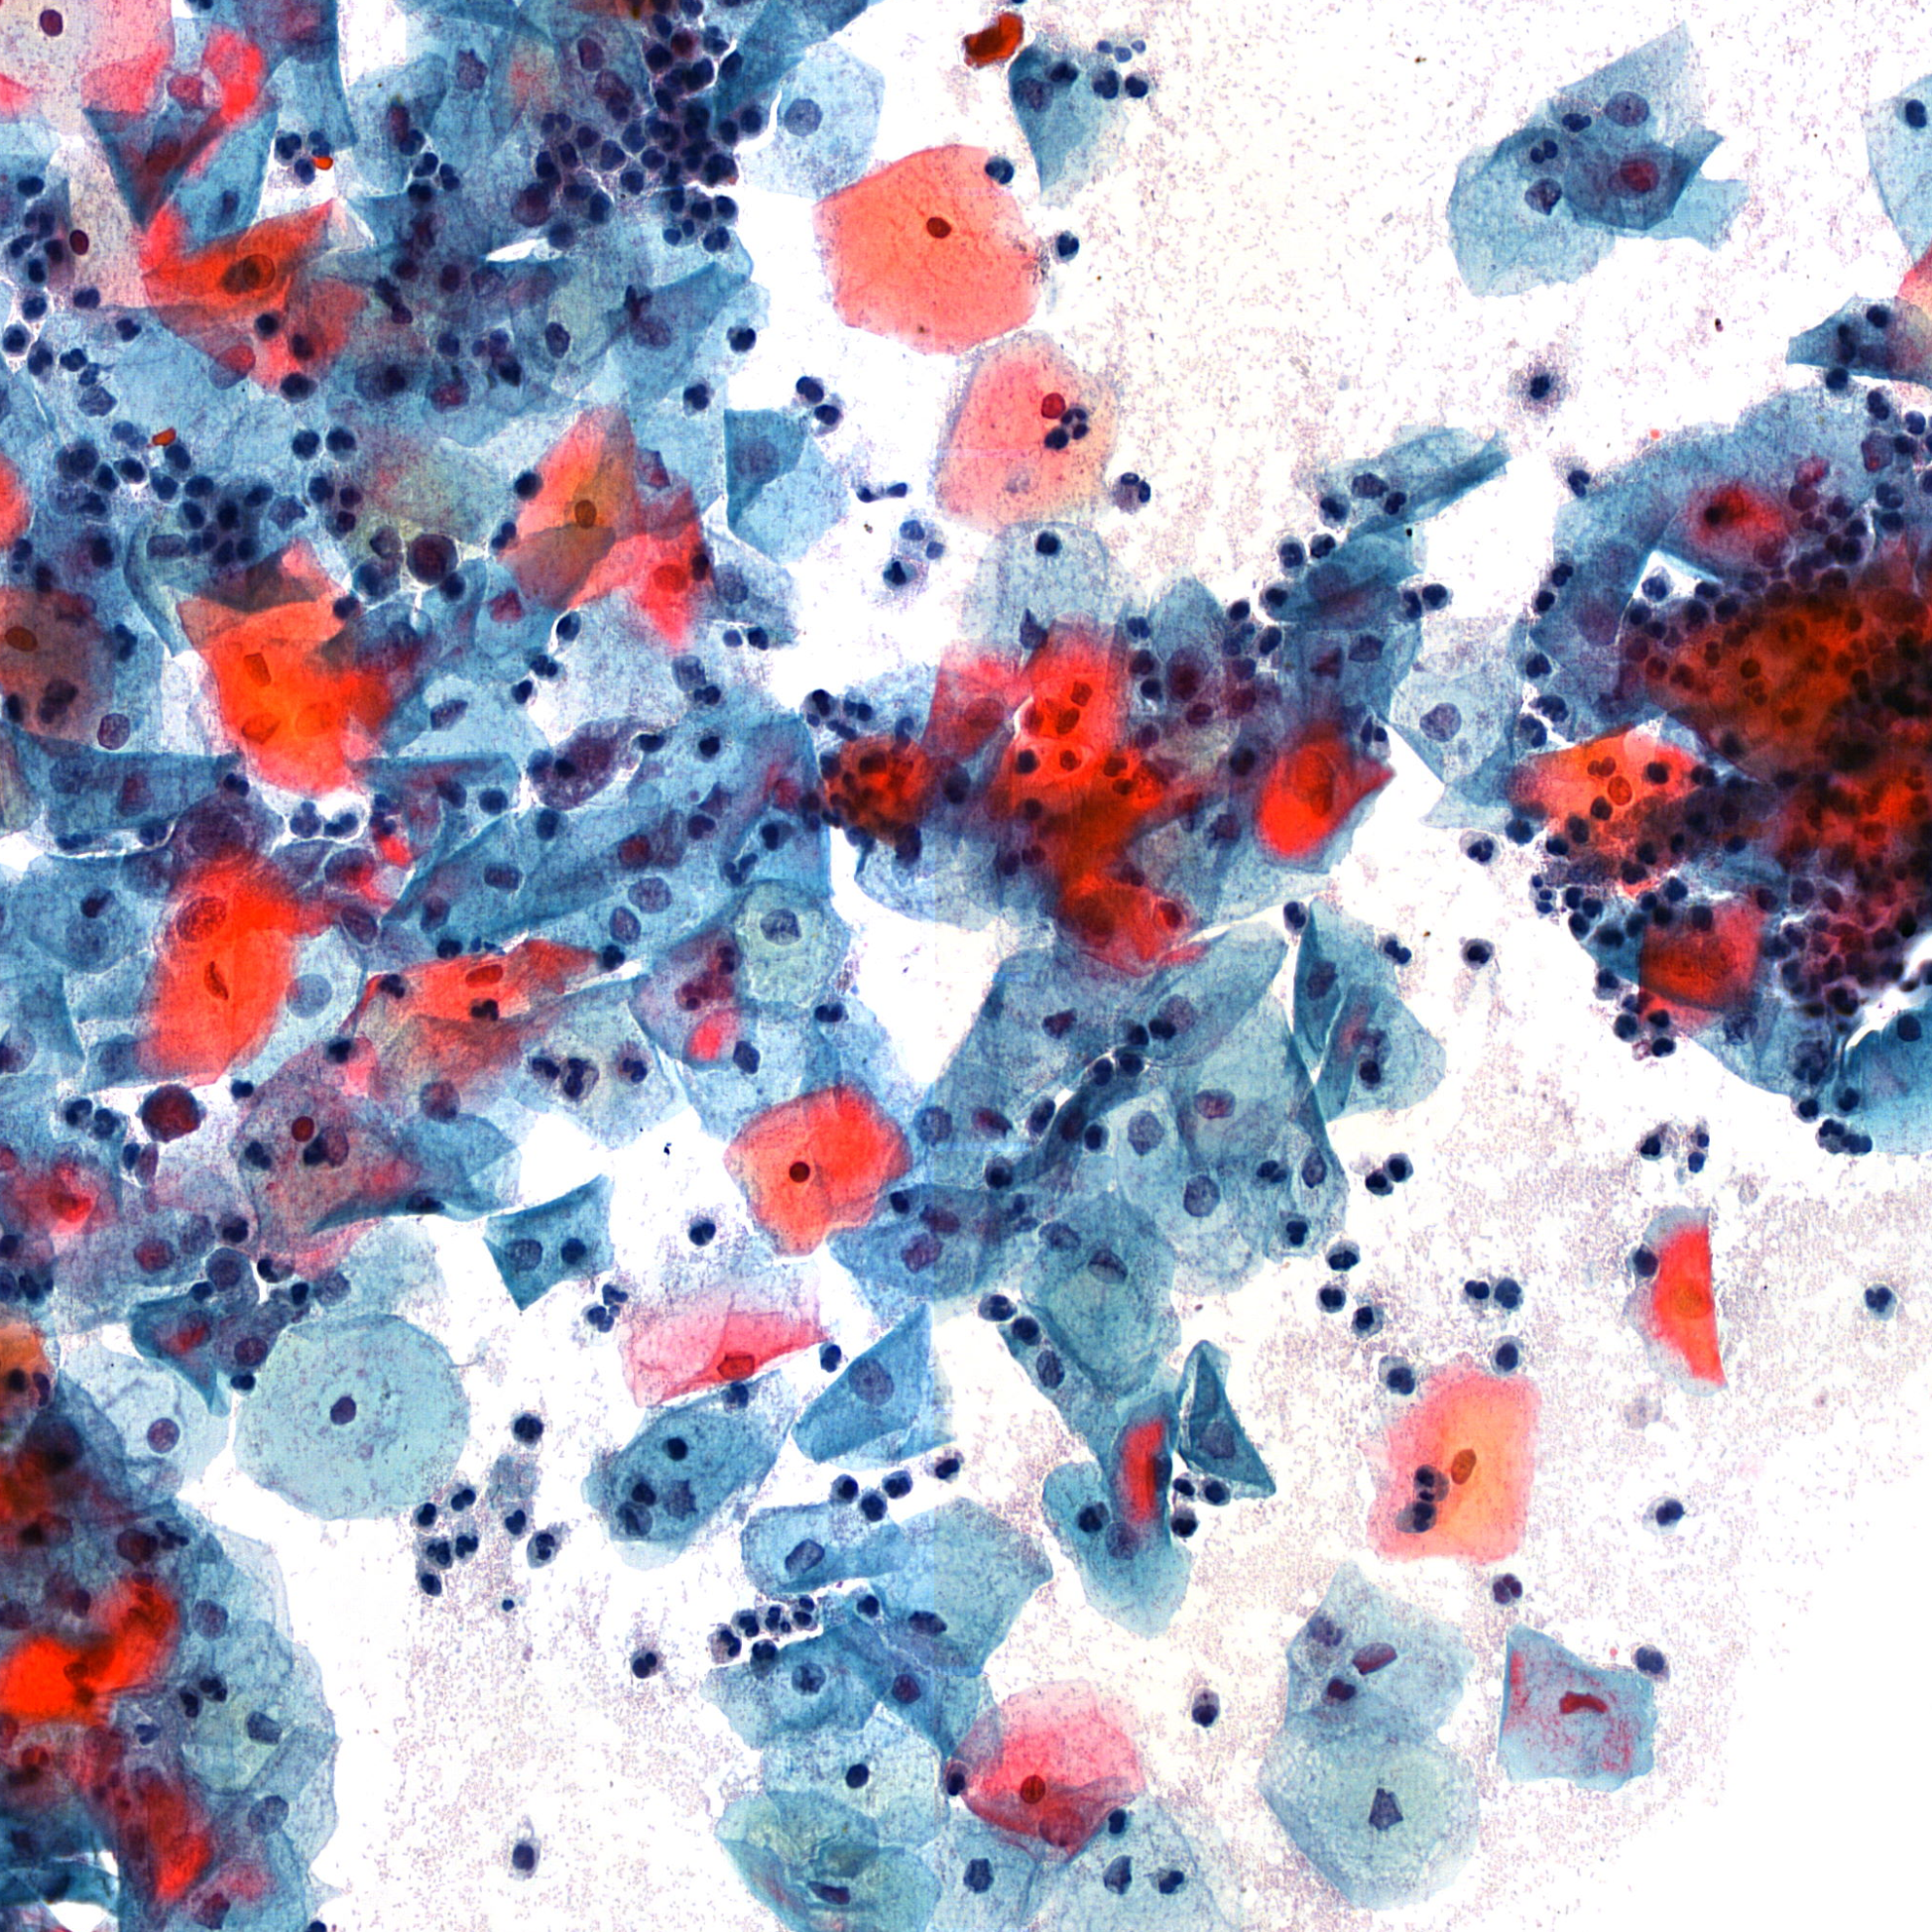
Digitized Pap smear, conventional preparation.
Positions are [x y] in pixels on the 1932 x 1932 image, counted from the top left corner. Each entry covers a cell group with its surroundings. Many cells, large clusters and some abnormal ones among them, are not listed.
Epithelial cell abnormality: [1068 96]; [1600 190]; [785 485]; [300 691]; [234 962]; [1370 1019]; [1255 1206]; [169 1330]; [354 1384]; [1113 1553]
No epithelial abnormality (NILM): [1906 165]; [1032 458]; [1458 1468]; [1574 1708]; [1370 1725]